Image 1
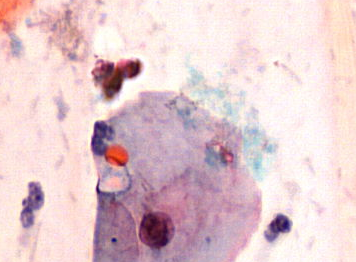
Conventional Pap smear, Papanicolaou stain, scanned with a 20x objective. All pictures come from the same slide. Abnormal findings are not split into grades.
Classified as negative for intraepithelial lesion or malignancy (NILM).
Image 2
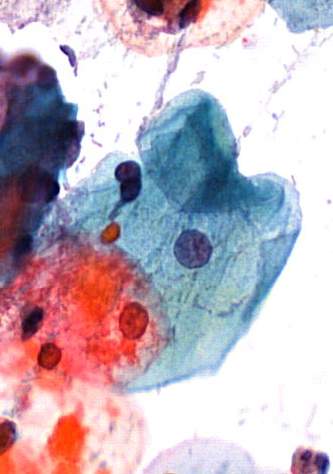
Interpretation: negative for intraepithelial lesion or malignancy (NILM).
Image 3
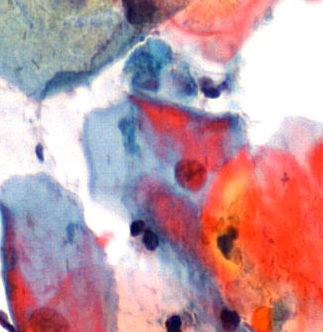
Seen here: negative for intraepithelial lesion or malignancy (NILM).
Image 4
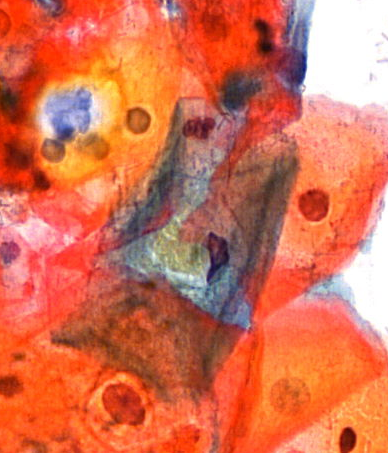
Classified as negative for intraepithelial lesion or malignancy (NILM).
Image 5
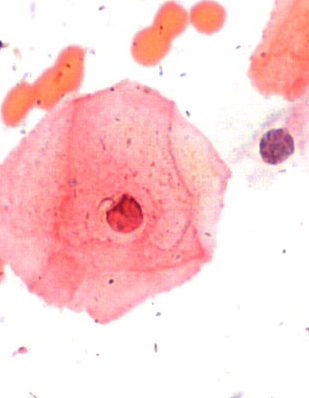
Negative for intraepithelial lesion or malignancy (NILM).